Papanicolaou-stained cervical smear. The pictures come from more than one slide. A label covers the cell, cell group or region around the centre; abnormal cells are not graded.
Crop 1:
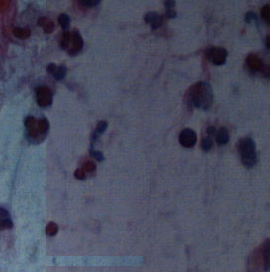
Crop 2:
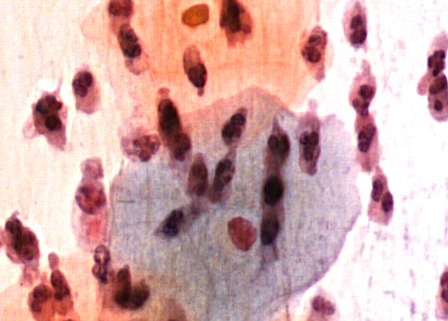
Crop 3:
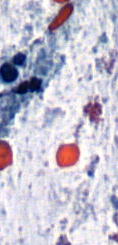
Crop 1: not interpretable
Crop 2: negative for intraepithelial lesion or malignancy (NILM)
Crop 3: not interpretable